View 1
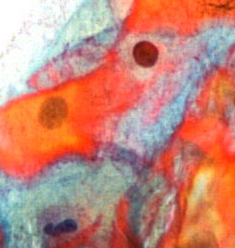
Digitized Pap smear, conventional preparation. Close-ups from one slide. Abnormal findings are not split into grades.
{"screening_result": "normal cells (NILM)"}
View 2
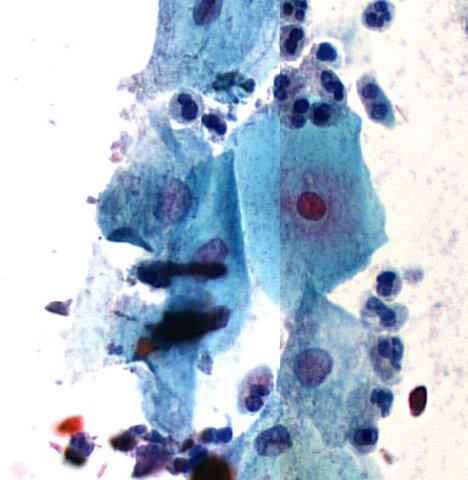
{"screening_result": "normal cells (NILM)"}